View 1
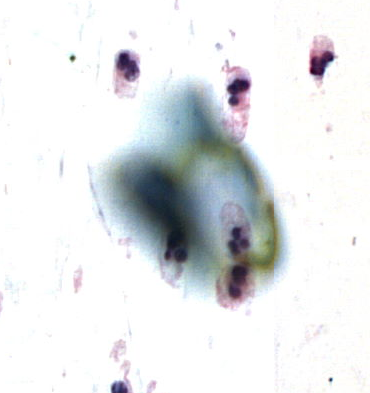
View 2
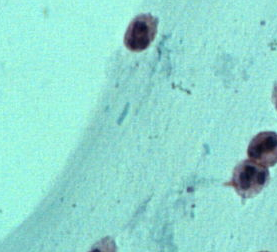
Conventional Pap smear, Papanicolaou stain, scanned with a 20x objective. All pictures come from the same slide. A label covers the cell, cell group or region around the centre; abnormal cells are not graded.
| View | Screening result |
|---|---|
| 1 | not suitable for evaluation |
| 2 | not suitable for evaluation |